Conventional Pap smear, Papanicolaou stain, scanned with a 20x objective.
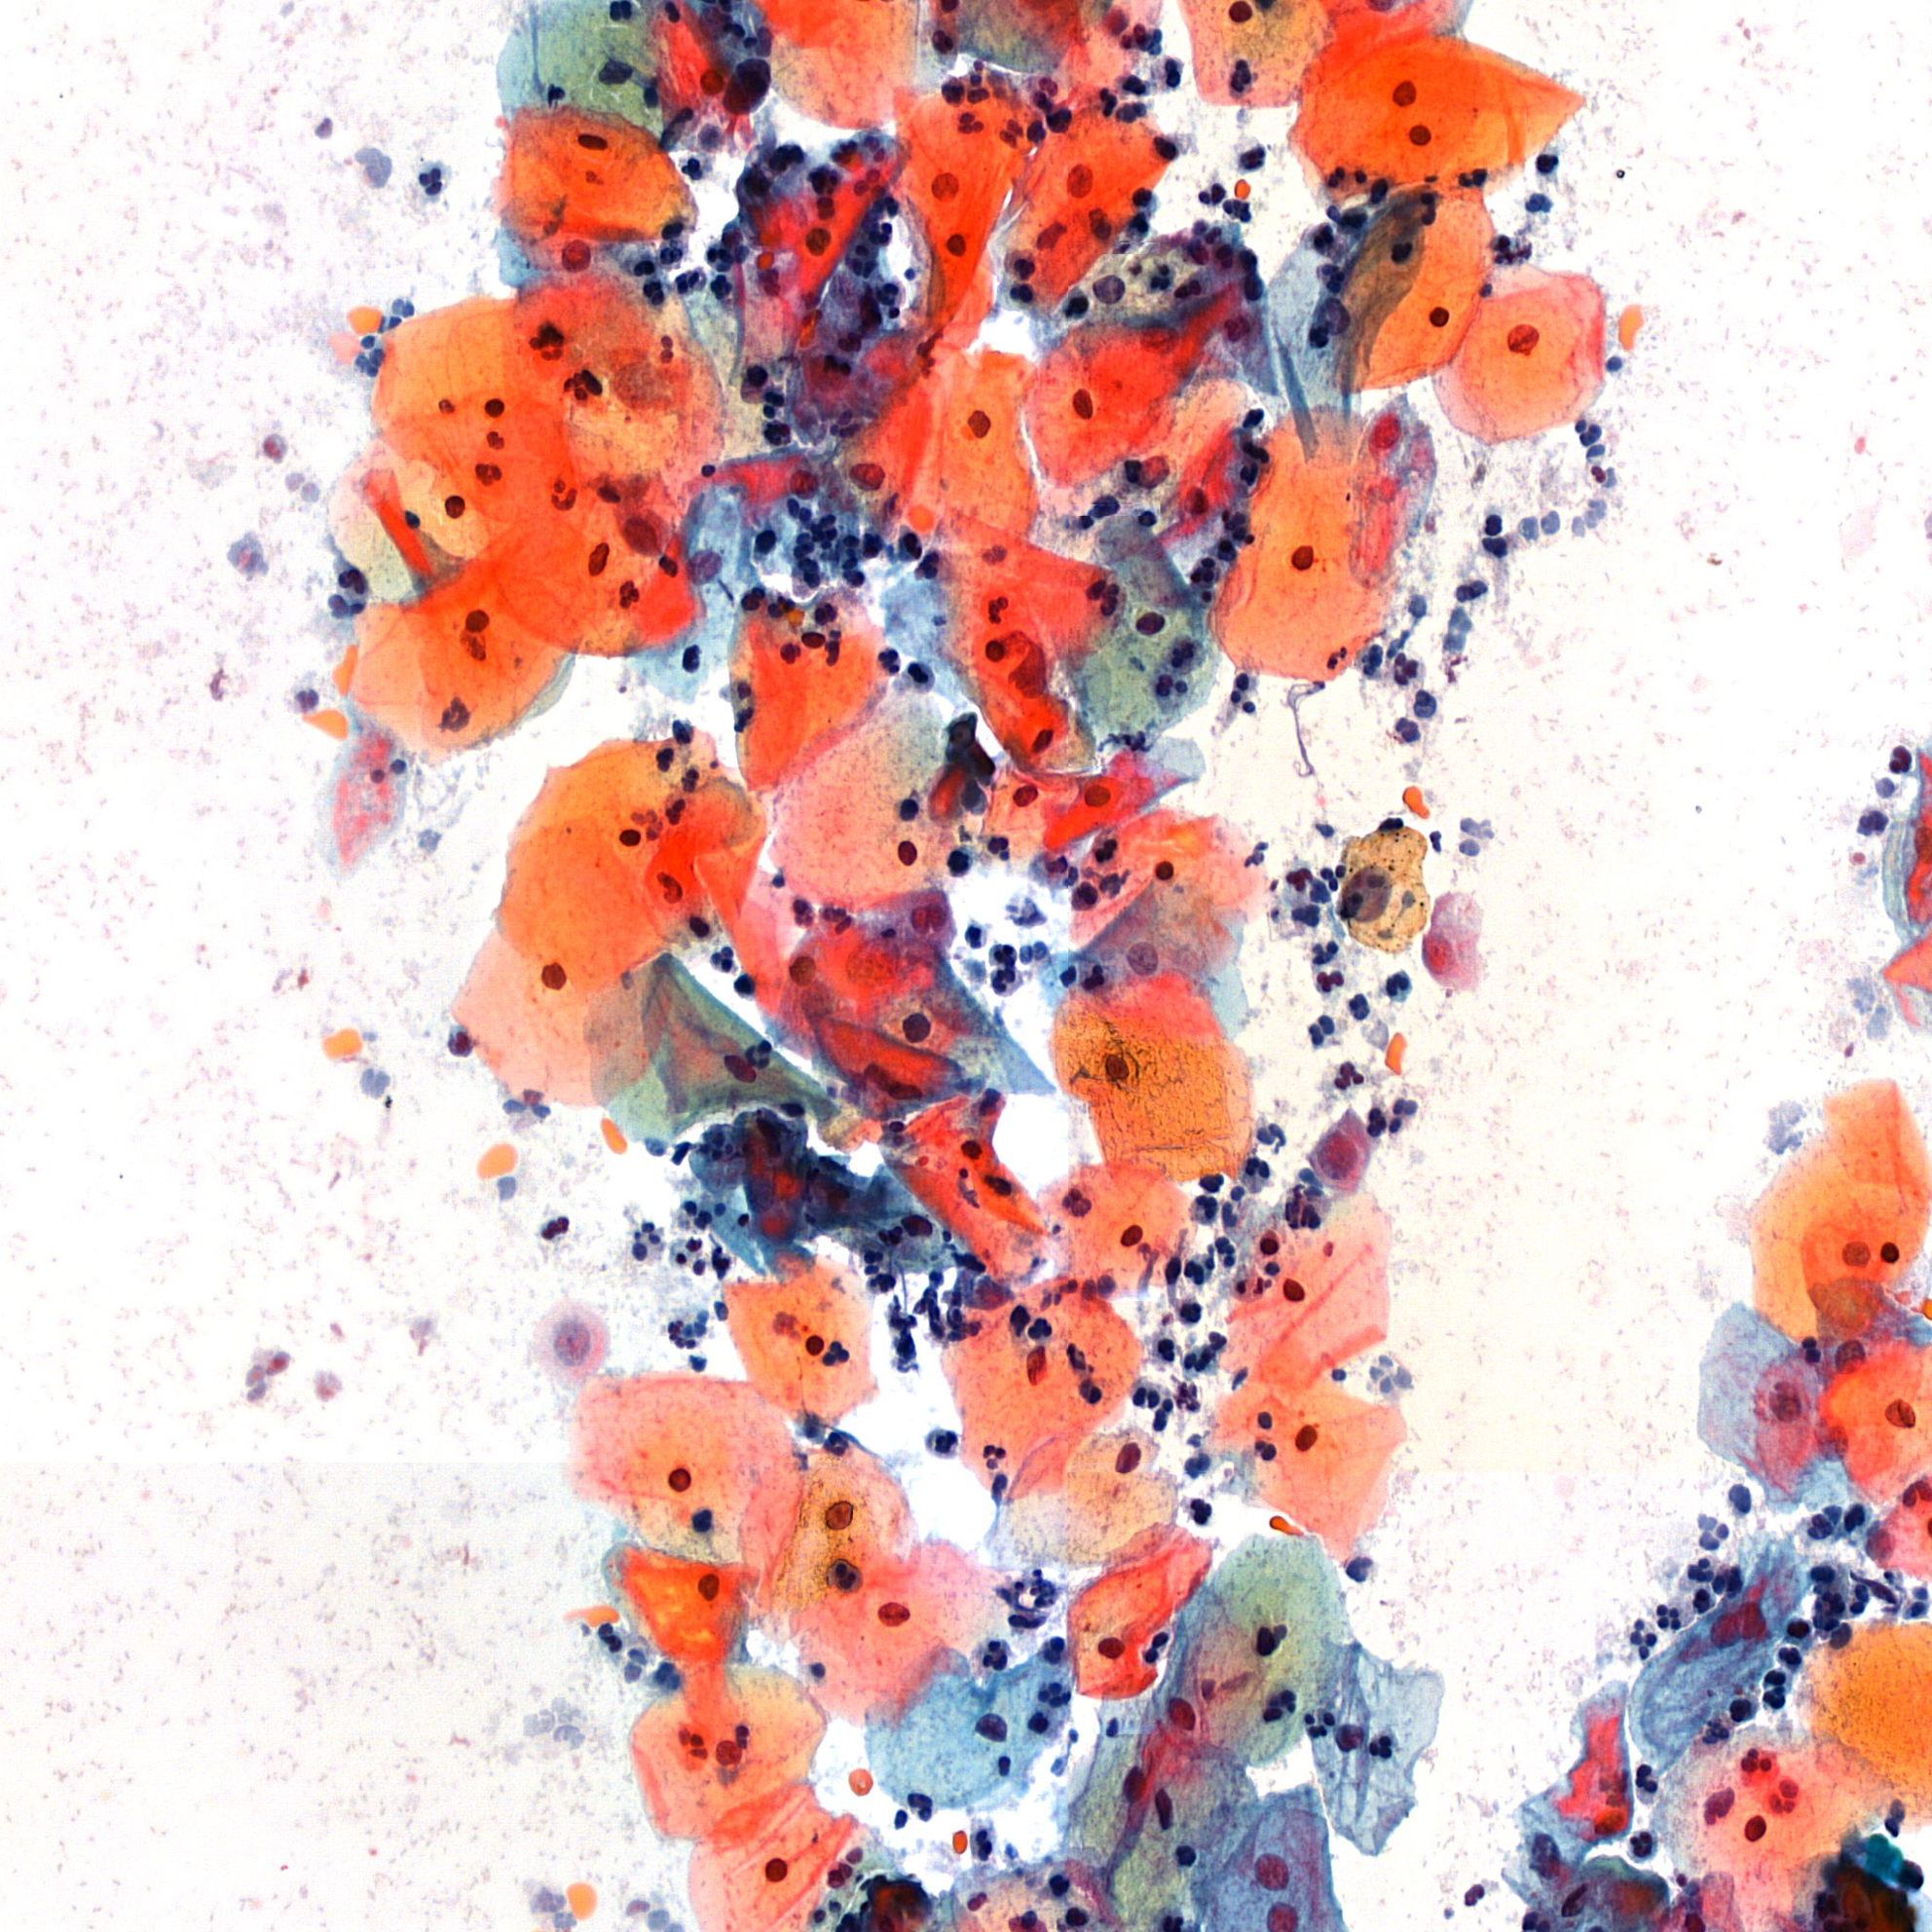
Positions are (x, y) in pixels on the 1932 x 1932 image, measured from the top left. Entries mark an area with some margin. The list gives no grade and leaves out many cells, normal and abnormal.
- (998, 19): not interpretable
- (588, 66): normal cells (NILM)
- (1208, 267): normal cells (NILM)
- (1362, 286): normal cells (NILM)
- (1134, 638): normal cells (NILM)
- (1155, 942): normal cells (NILM)
- (950, 1009): normal cells (NILM)
- (680, 1044): normal cells (NILM)
- (1773, 1404): normal cells (NILM)
- (964, 1723): normal cells (NILM)
- (1569, 1928): not interpretable